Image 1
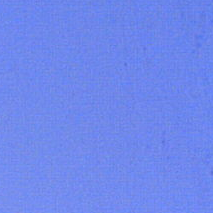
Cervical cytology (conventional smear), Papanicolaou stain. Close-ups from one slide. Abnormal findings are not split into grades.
Screening result: not suitable for evaluation
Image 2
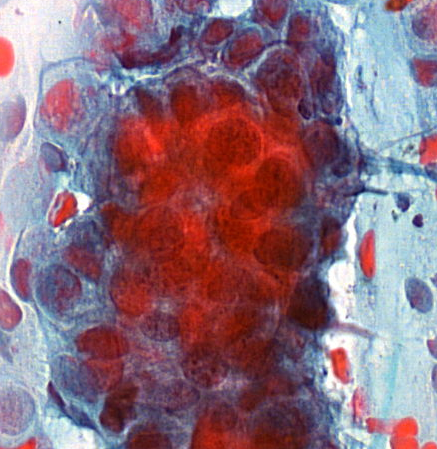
Screening result: epithelial cell abnormality